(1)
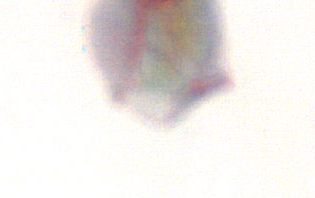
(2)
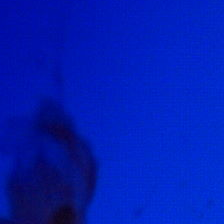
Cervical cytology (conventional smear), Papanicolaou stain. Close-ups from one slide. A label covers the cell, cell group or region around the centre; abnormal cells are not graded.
Image 1: unsuitable for assessment
Image 2: unsuitable for assessment